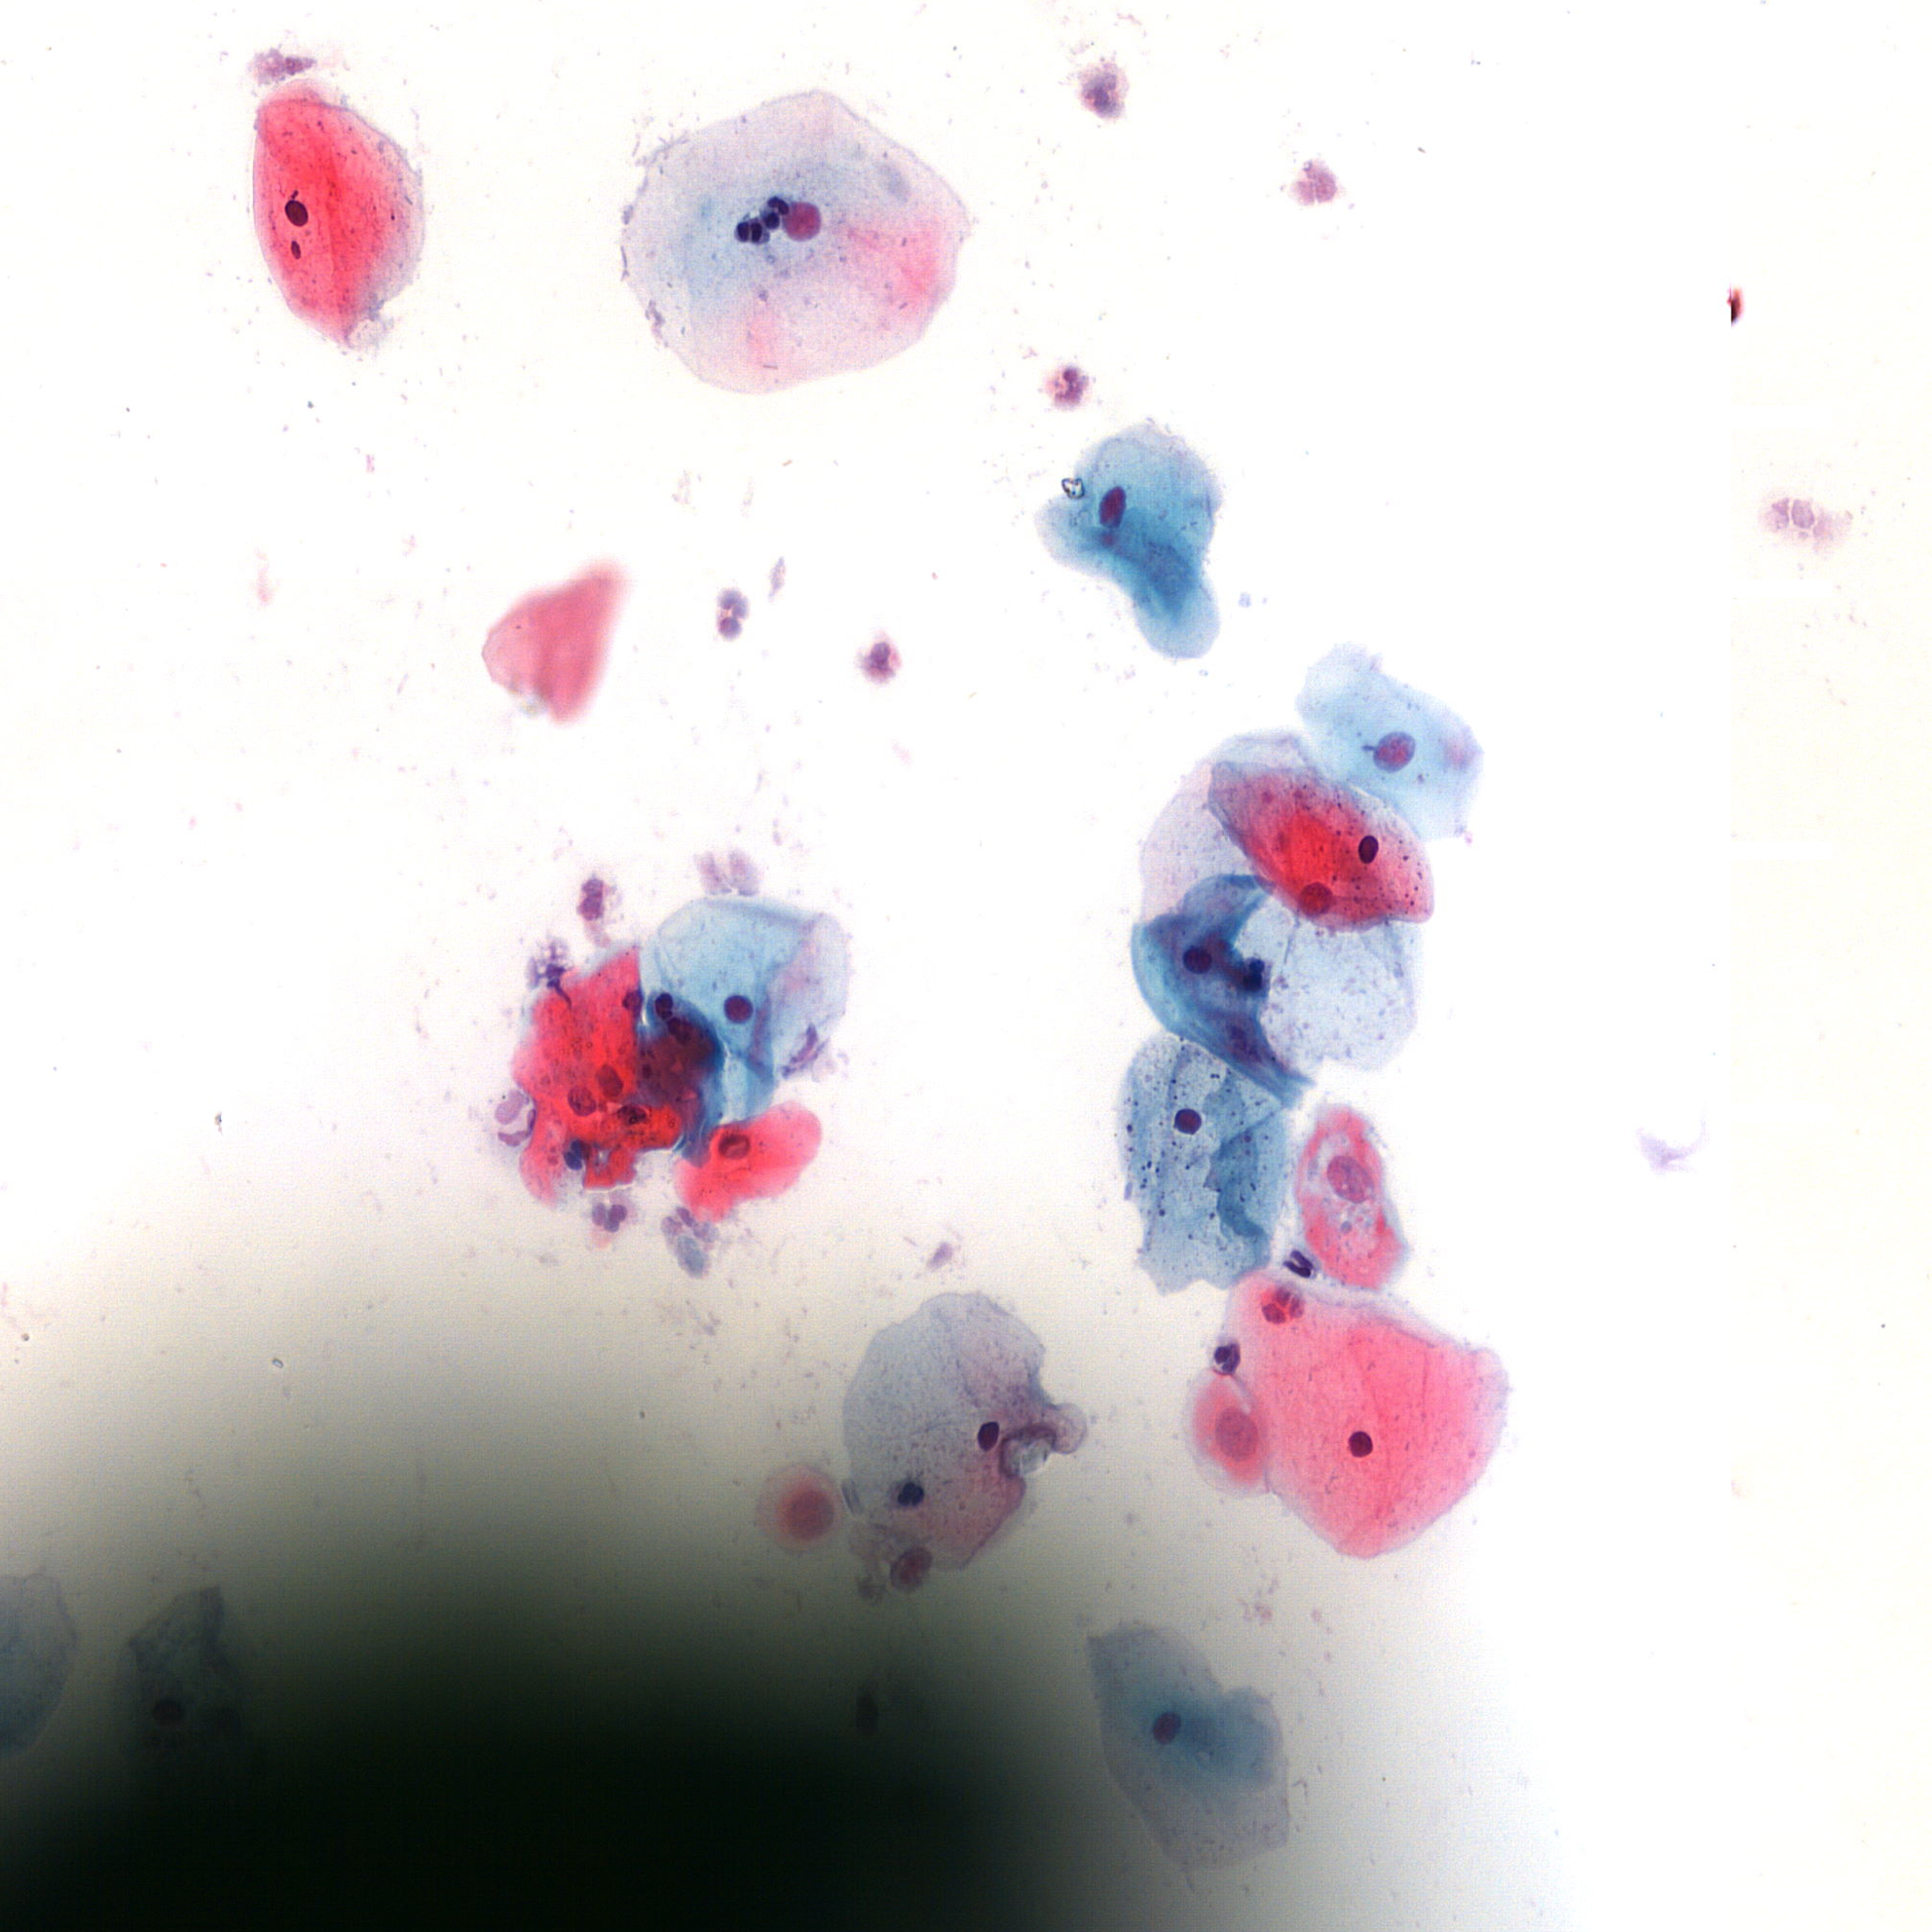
Conventional Pap smear, Papanicolaou stain, scanned with a 20x objective.
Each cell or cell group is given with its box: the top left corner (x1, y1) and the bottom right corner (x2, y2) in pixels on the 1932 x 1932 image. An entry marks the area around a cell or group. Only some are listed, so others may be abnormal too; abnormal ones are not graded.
- x1=1003, y1=1542, x2=1361, y2=1884: negative for intraepithelial lesion or malignancy (NILM)